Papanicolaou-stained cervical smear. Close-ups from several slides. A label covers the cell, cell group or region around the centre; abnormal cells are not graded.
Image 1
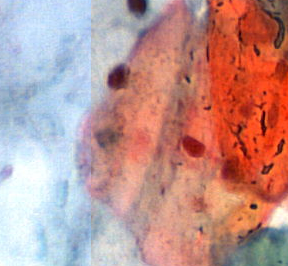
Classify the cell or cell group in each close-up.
Seen here: normal cells (NILM).
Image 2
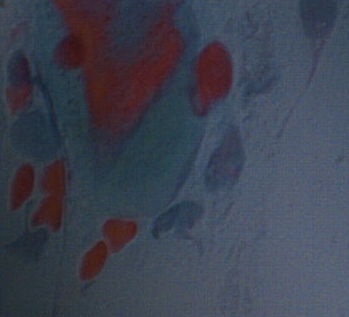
Seen here: unsuitable for assessment.
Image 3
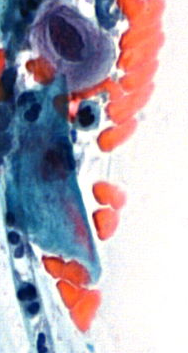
Abnormal epithelial cells.
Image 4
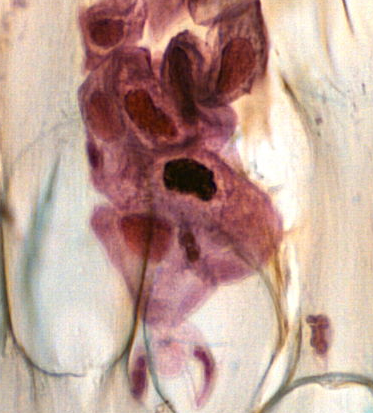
Read as abnormal epithelial cells.
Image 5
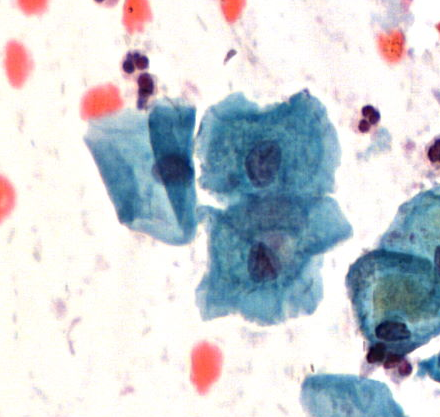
Read as normal cells (NILM).